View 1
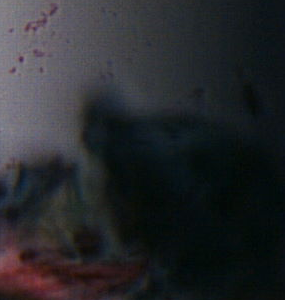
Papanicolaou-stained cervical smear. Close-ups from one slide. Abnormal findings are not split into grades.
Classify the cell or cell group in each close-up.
Read as unsuitable for assessment.
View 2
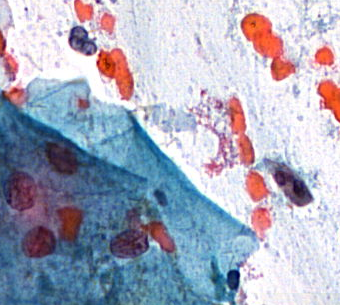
Normal cells (NILM).
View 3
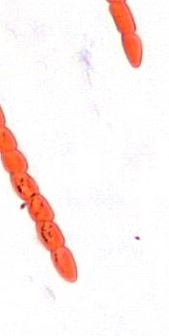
Seen here: unsuitable for assessment.
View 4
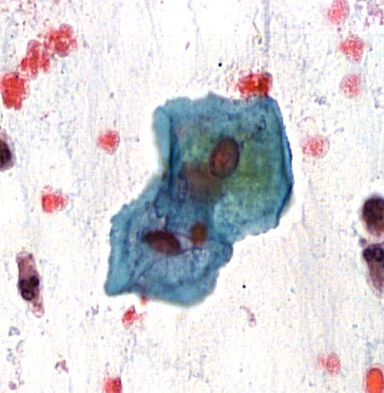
Interpretation: normal cells (NILM).
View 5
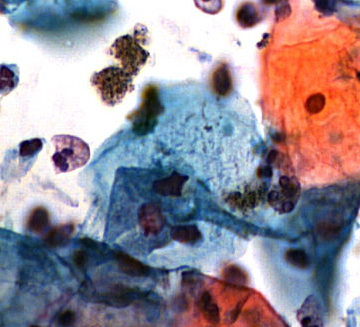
Interpretation: normal cells (NILM).
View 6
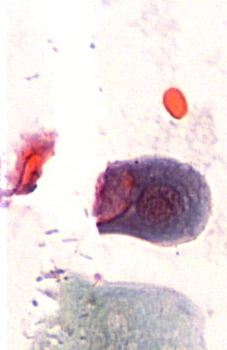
Read as normal cells (NILM).
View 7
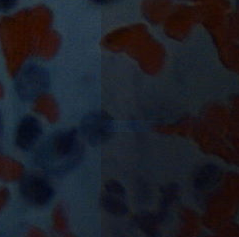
Read as unsuitable for assessment.
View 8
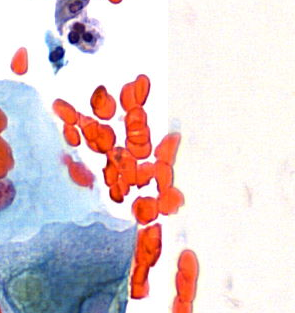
Unsuitable for assessment.